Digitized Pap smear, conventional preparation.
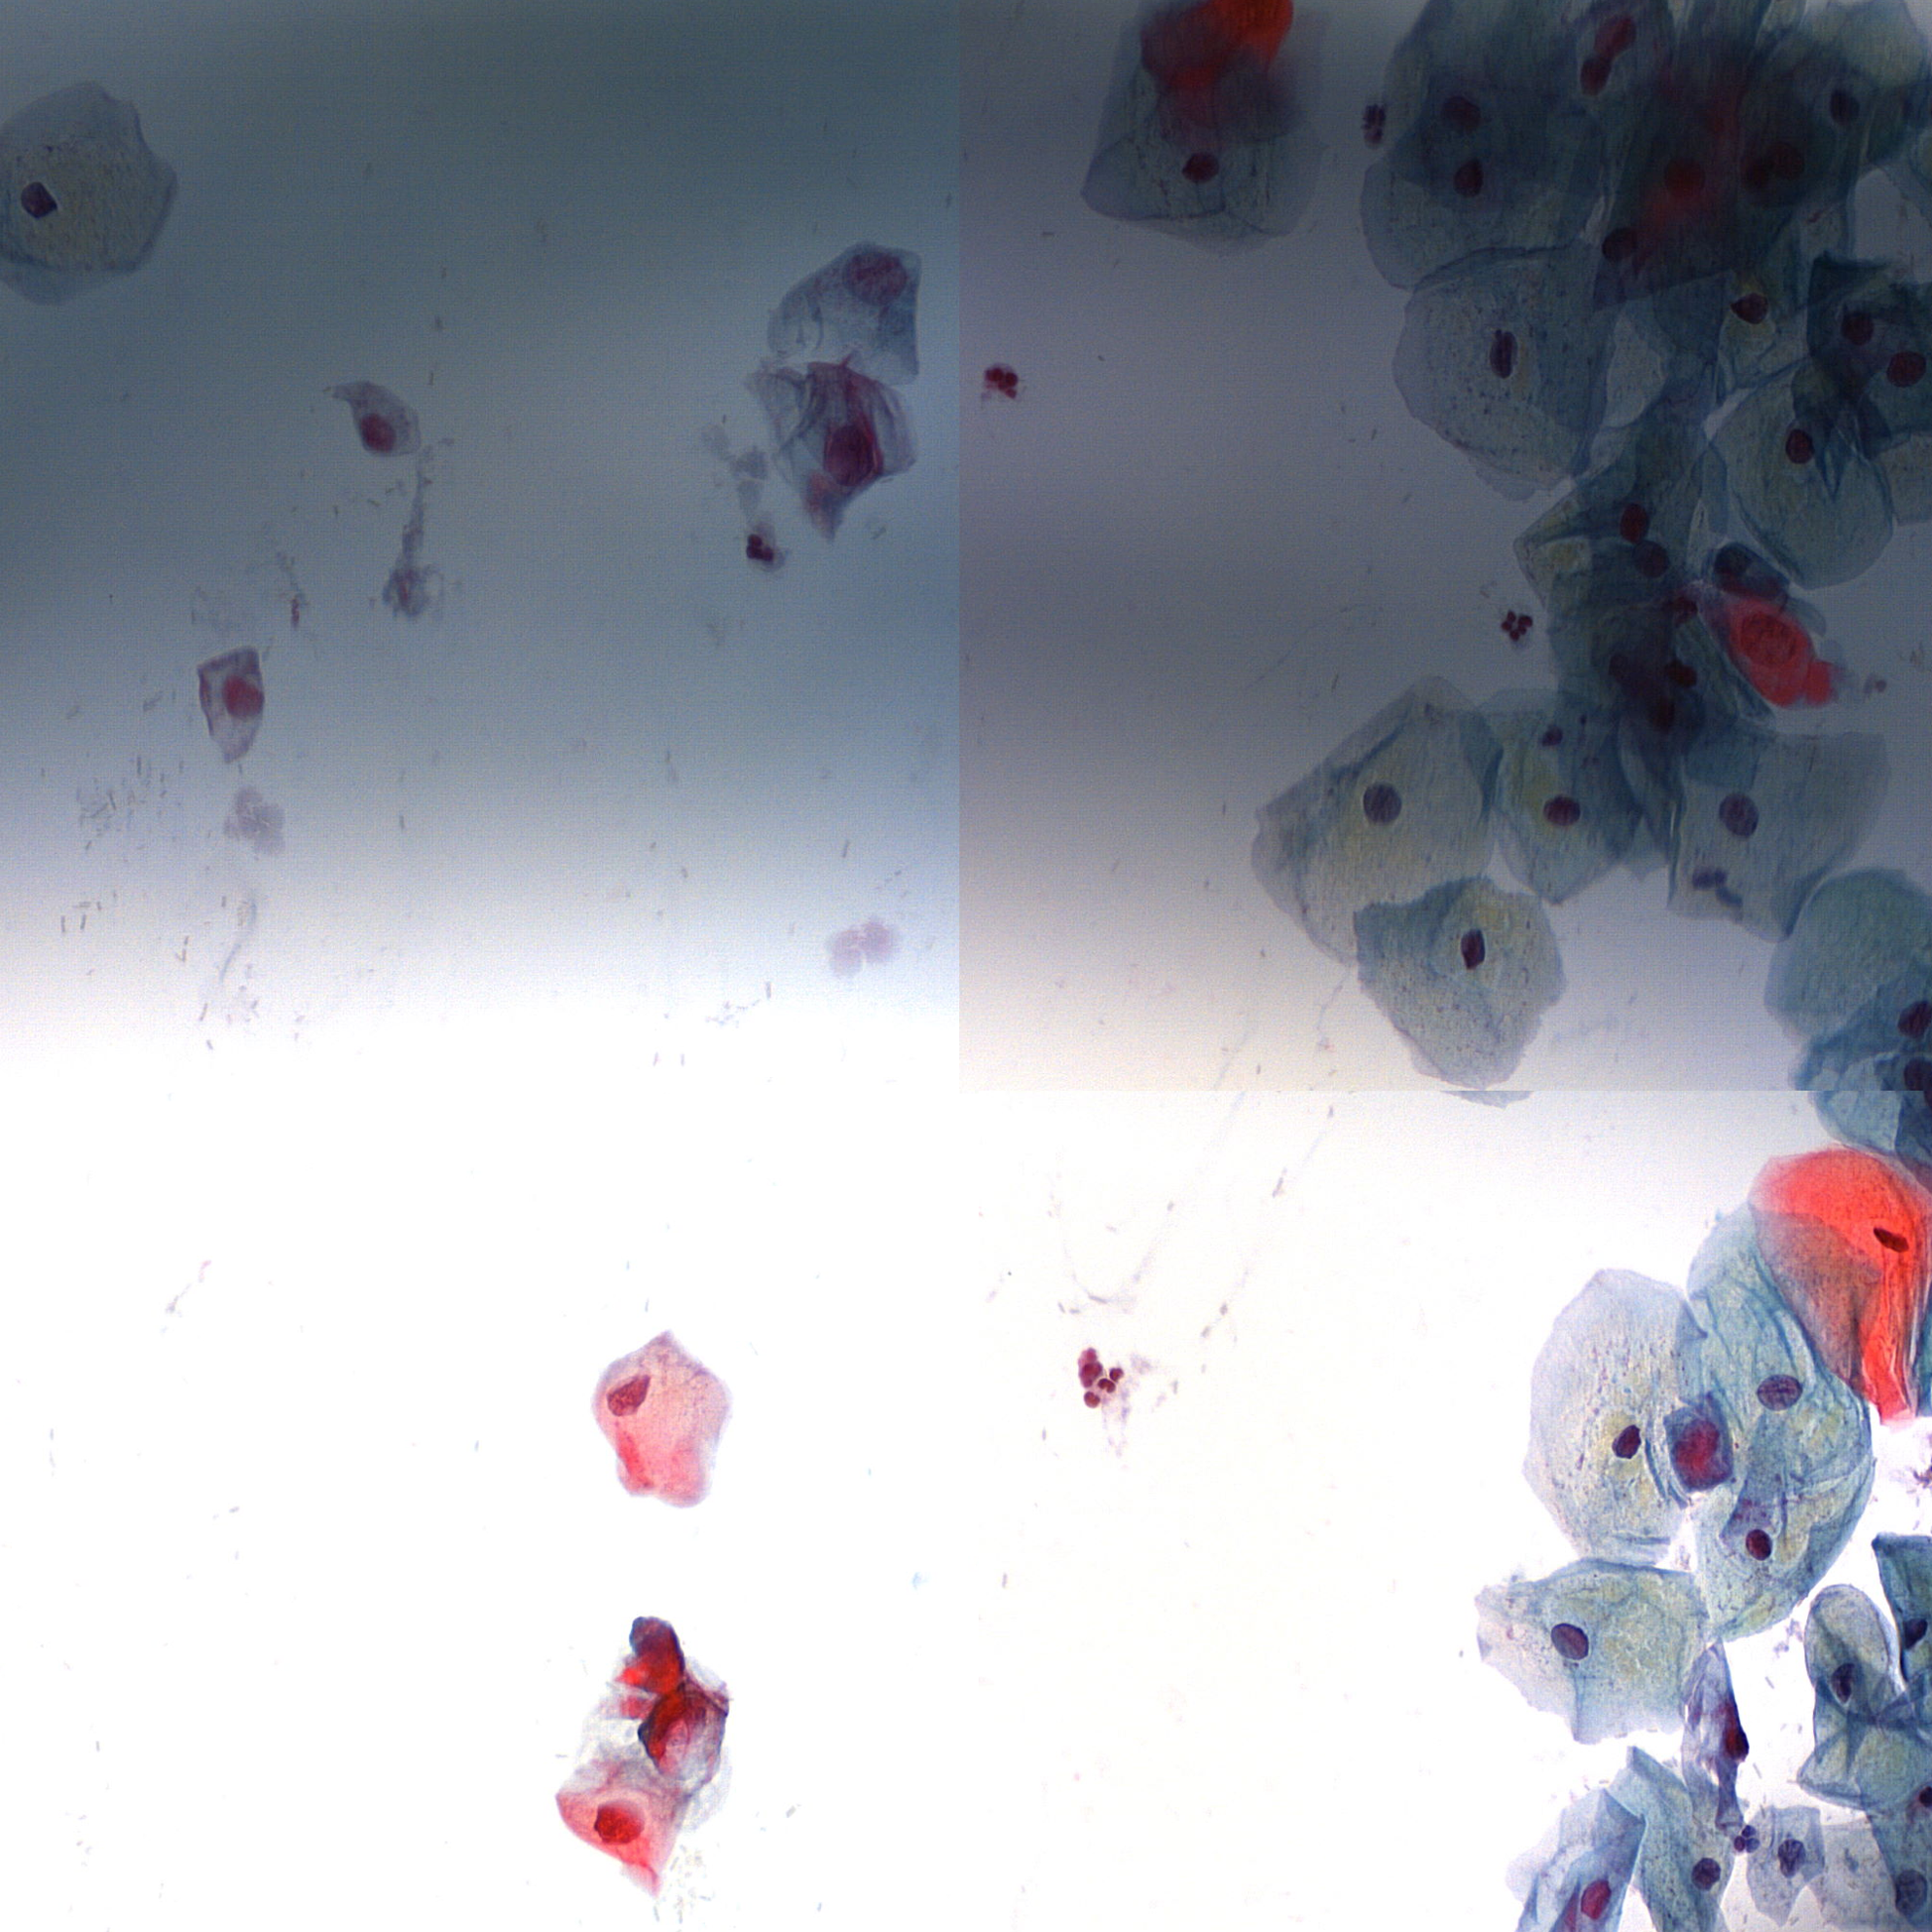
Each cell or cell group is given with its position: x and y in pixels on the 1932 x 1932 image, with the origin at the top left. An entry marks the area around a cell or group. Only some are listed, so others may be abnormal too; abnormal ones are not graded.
Abnormal cells (epithelial cell abnormality): x=642, y=1754
Negative for intraepithelial lesion or malignancy (NILM): x=1438, y=965; x=658, y=1417; x=1911, y=1578; x=1816, y=1584; x=1602, y=1620; x=1638, y=1818
Not interpretable: x=1847, y=1004